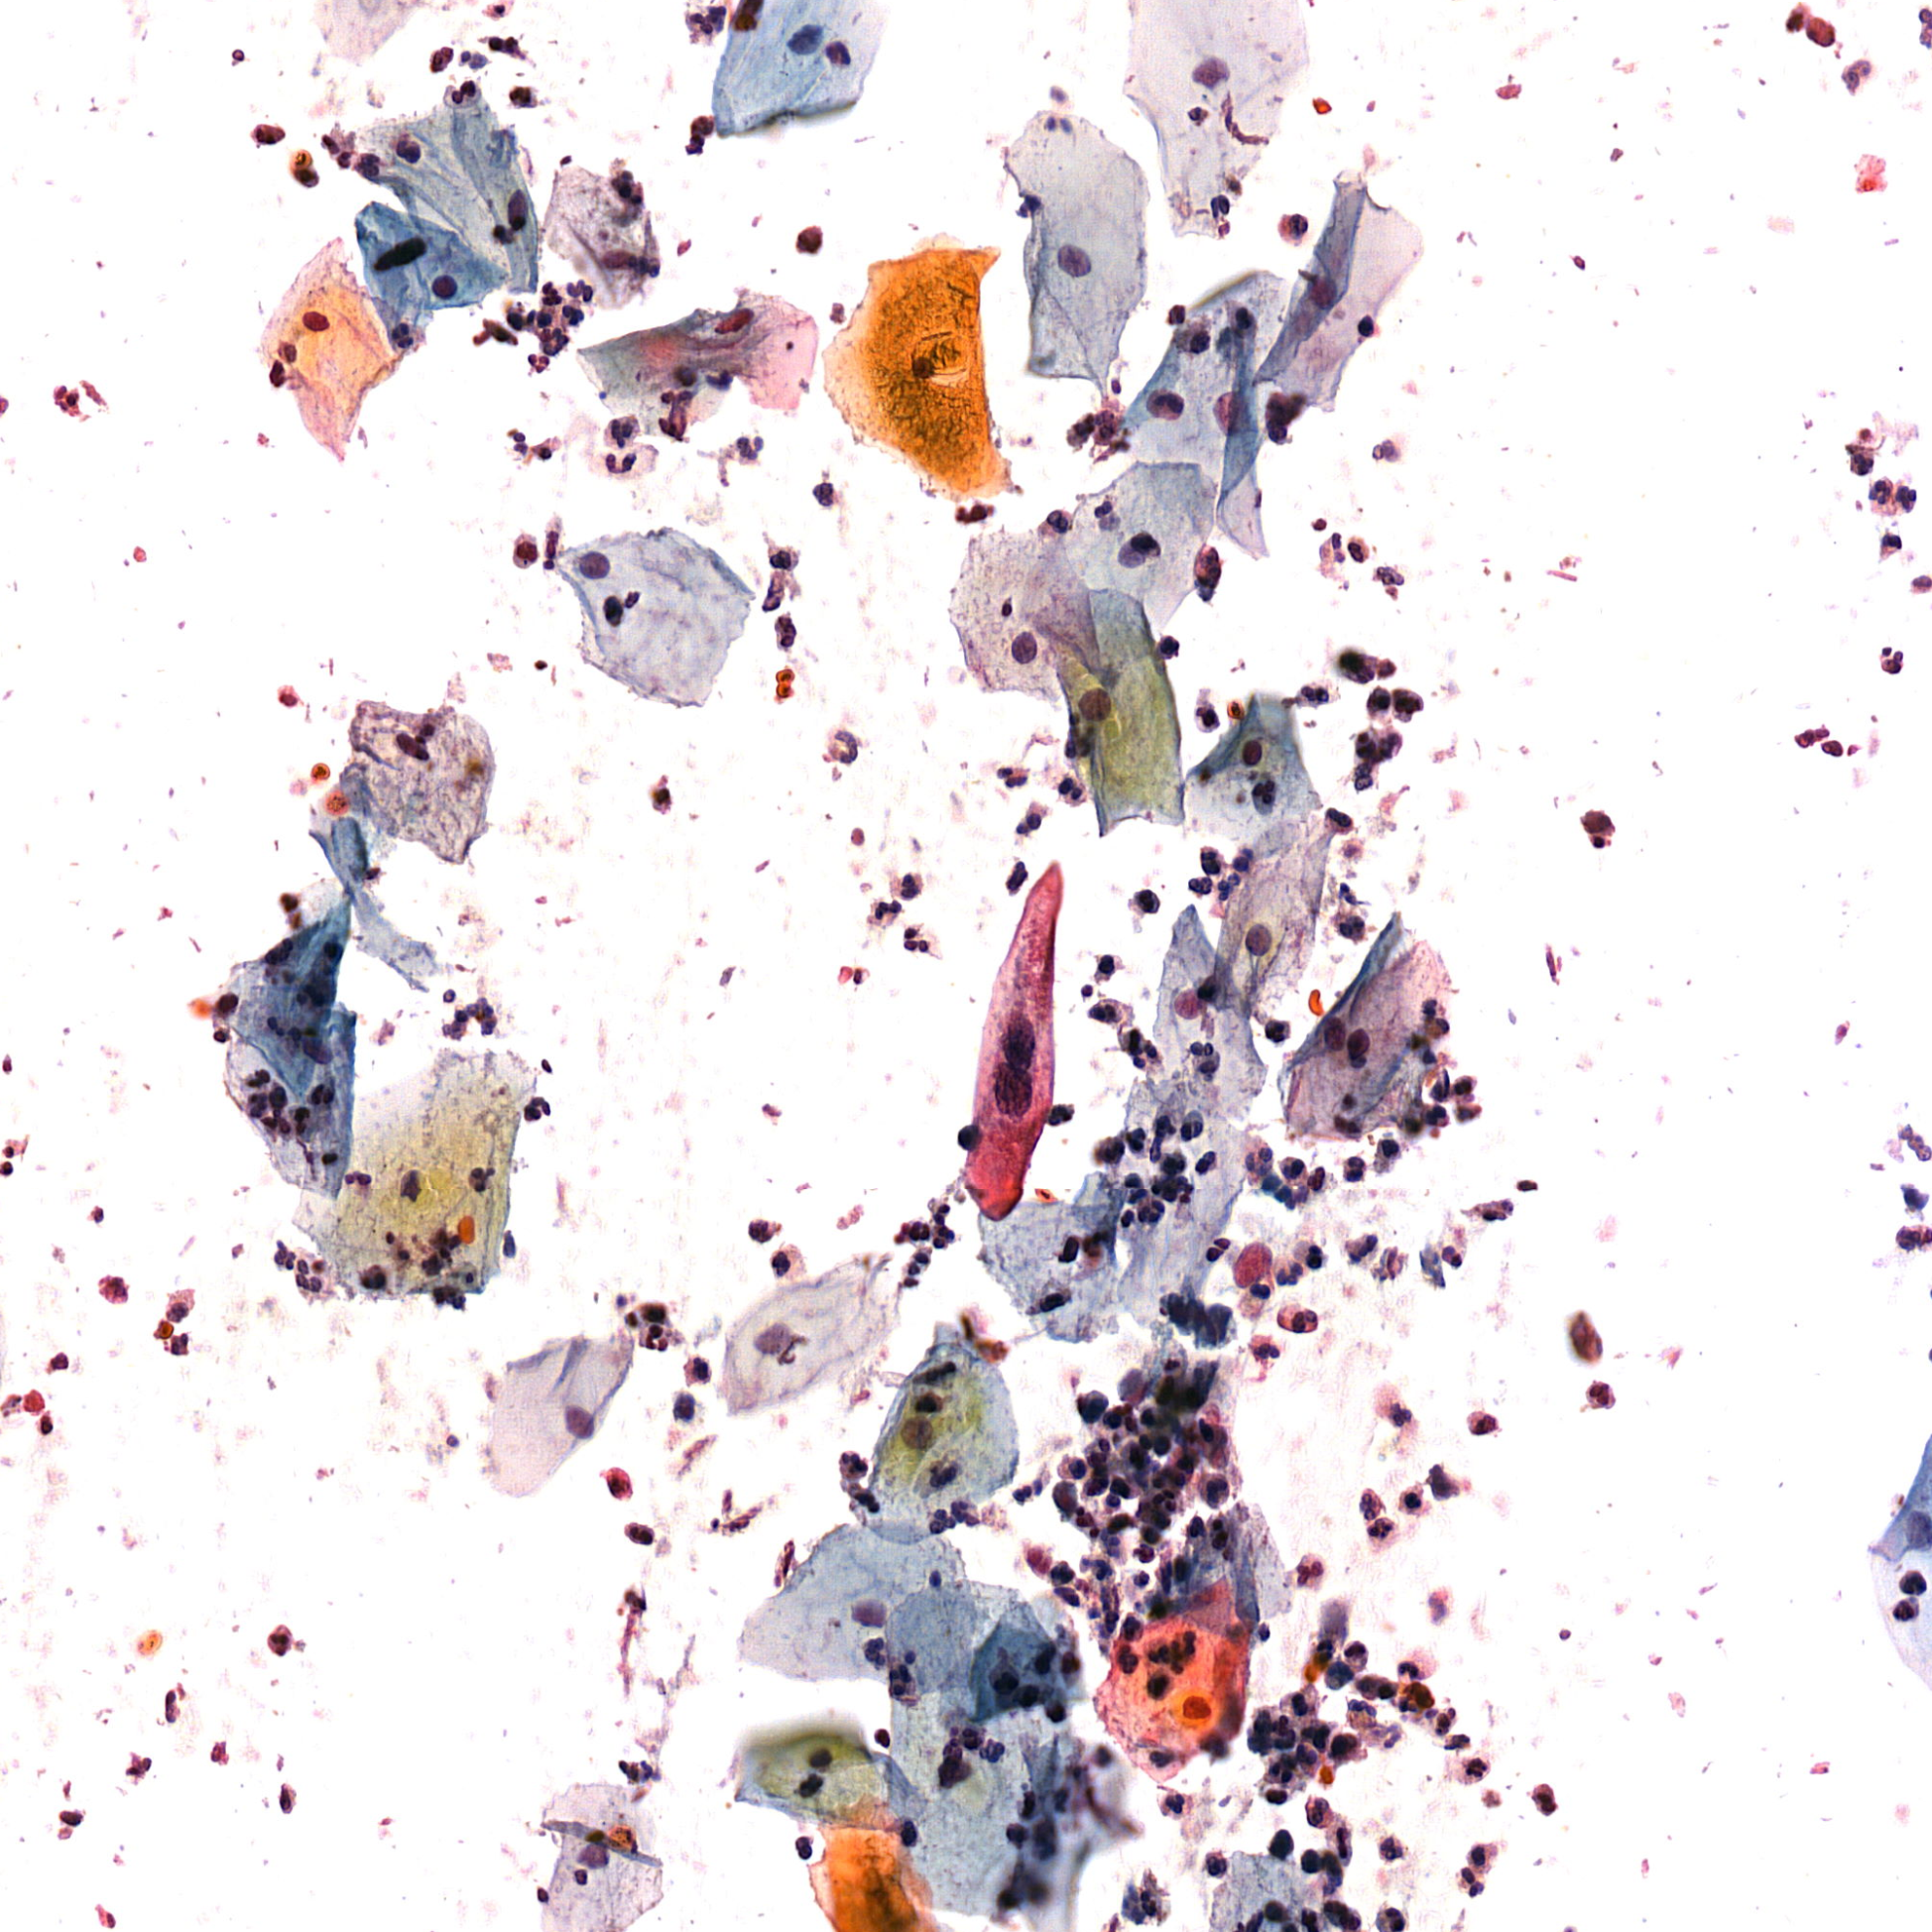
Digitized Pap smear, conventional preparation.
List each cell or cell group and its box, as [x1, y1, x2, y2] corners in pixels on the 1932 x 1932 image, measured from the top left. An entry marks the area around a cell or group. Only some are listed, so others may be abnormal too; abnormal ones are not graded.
- [1171, 110, 1513, 496]: normal cells (NILM)
- [520, 201, 894, 523]: normal cells (NILM)
- [870, 802, 1165, 1309]: abnormal cells (epithelial cell abnormality)
- [395, 1245, 711, 1558]: normal cells (NILM)